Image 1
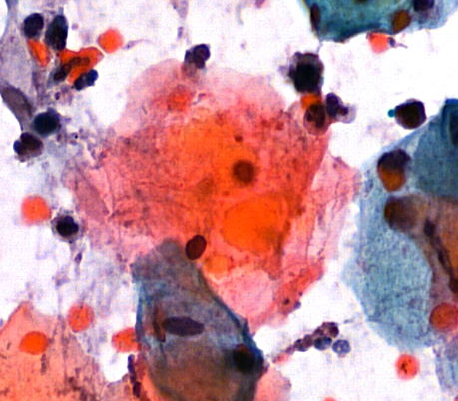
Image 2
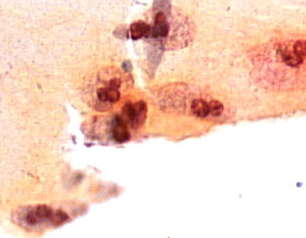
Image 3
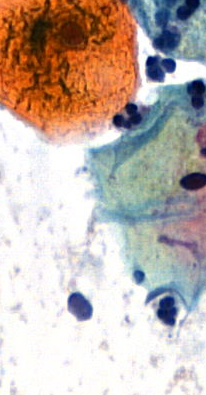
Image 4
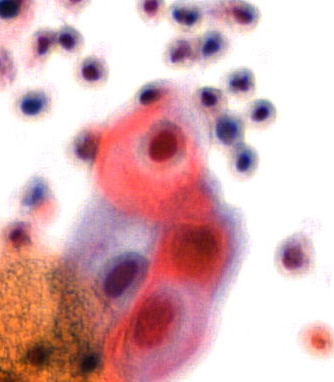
Digitized Pap smear, conventional preparation.
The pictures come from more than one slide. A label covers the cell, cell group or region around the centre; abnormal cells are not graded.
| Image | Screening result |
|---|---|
| 1 | normal cells (NILM) |
| 2 | abnormal epithelial cells |
| 3 | not interpretable |
| 4 | abnormal epithelial cells |